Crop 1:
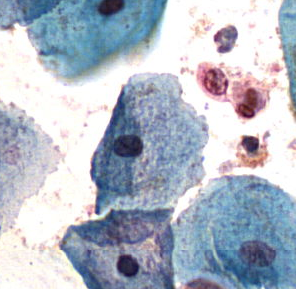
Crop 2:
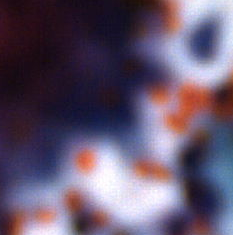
Digitized Pap smear, conventional preparation.
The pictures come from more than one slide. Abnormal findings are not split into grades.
{"crop_1": "normal cells (NILM)", "crop_2": "not interpretable"}